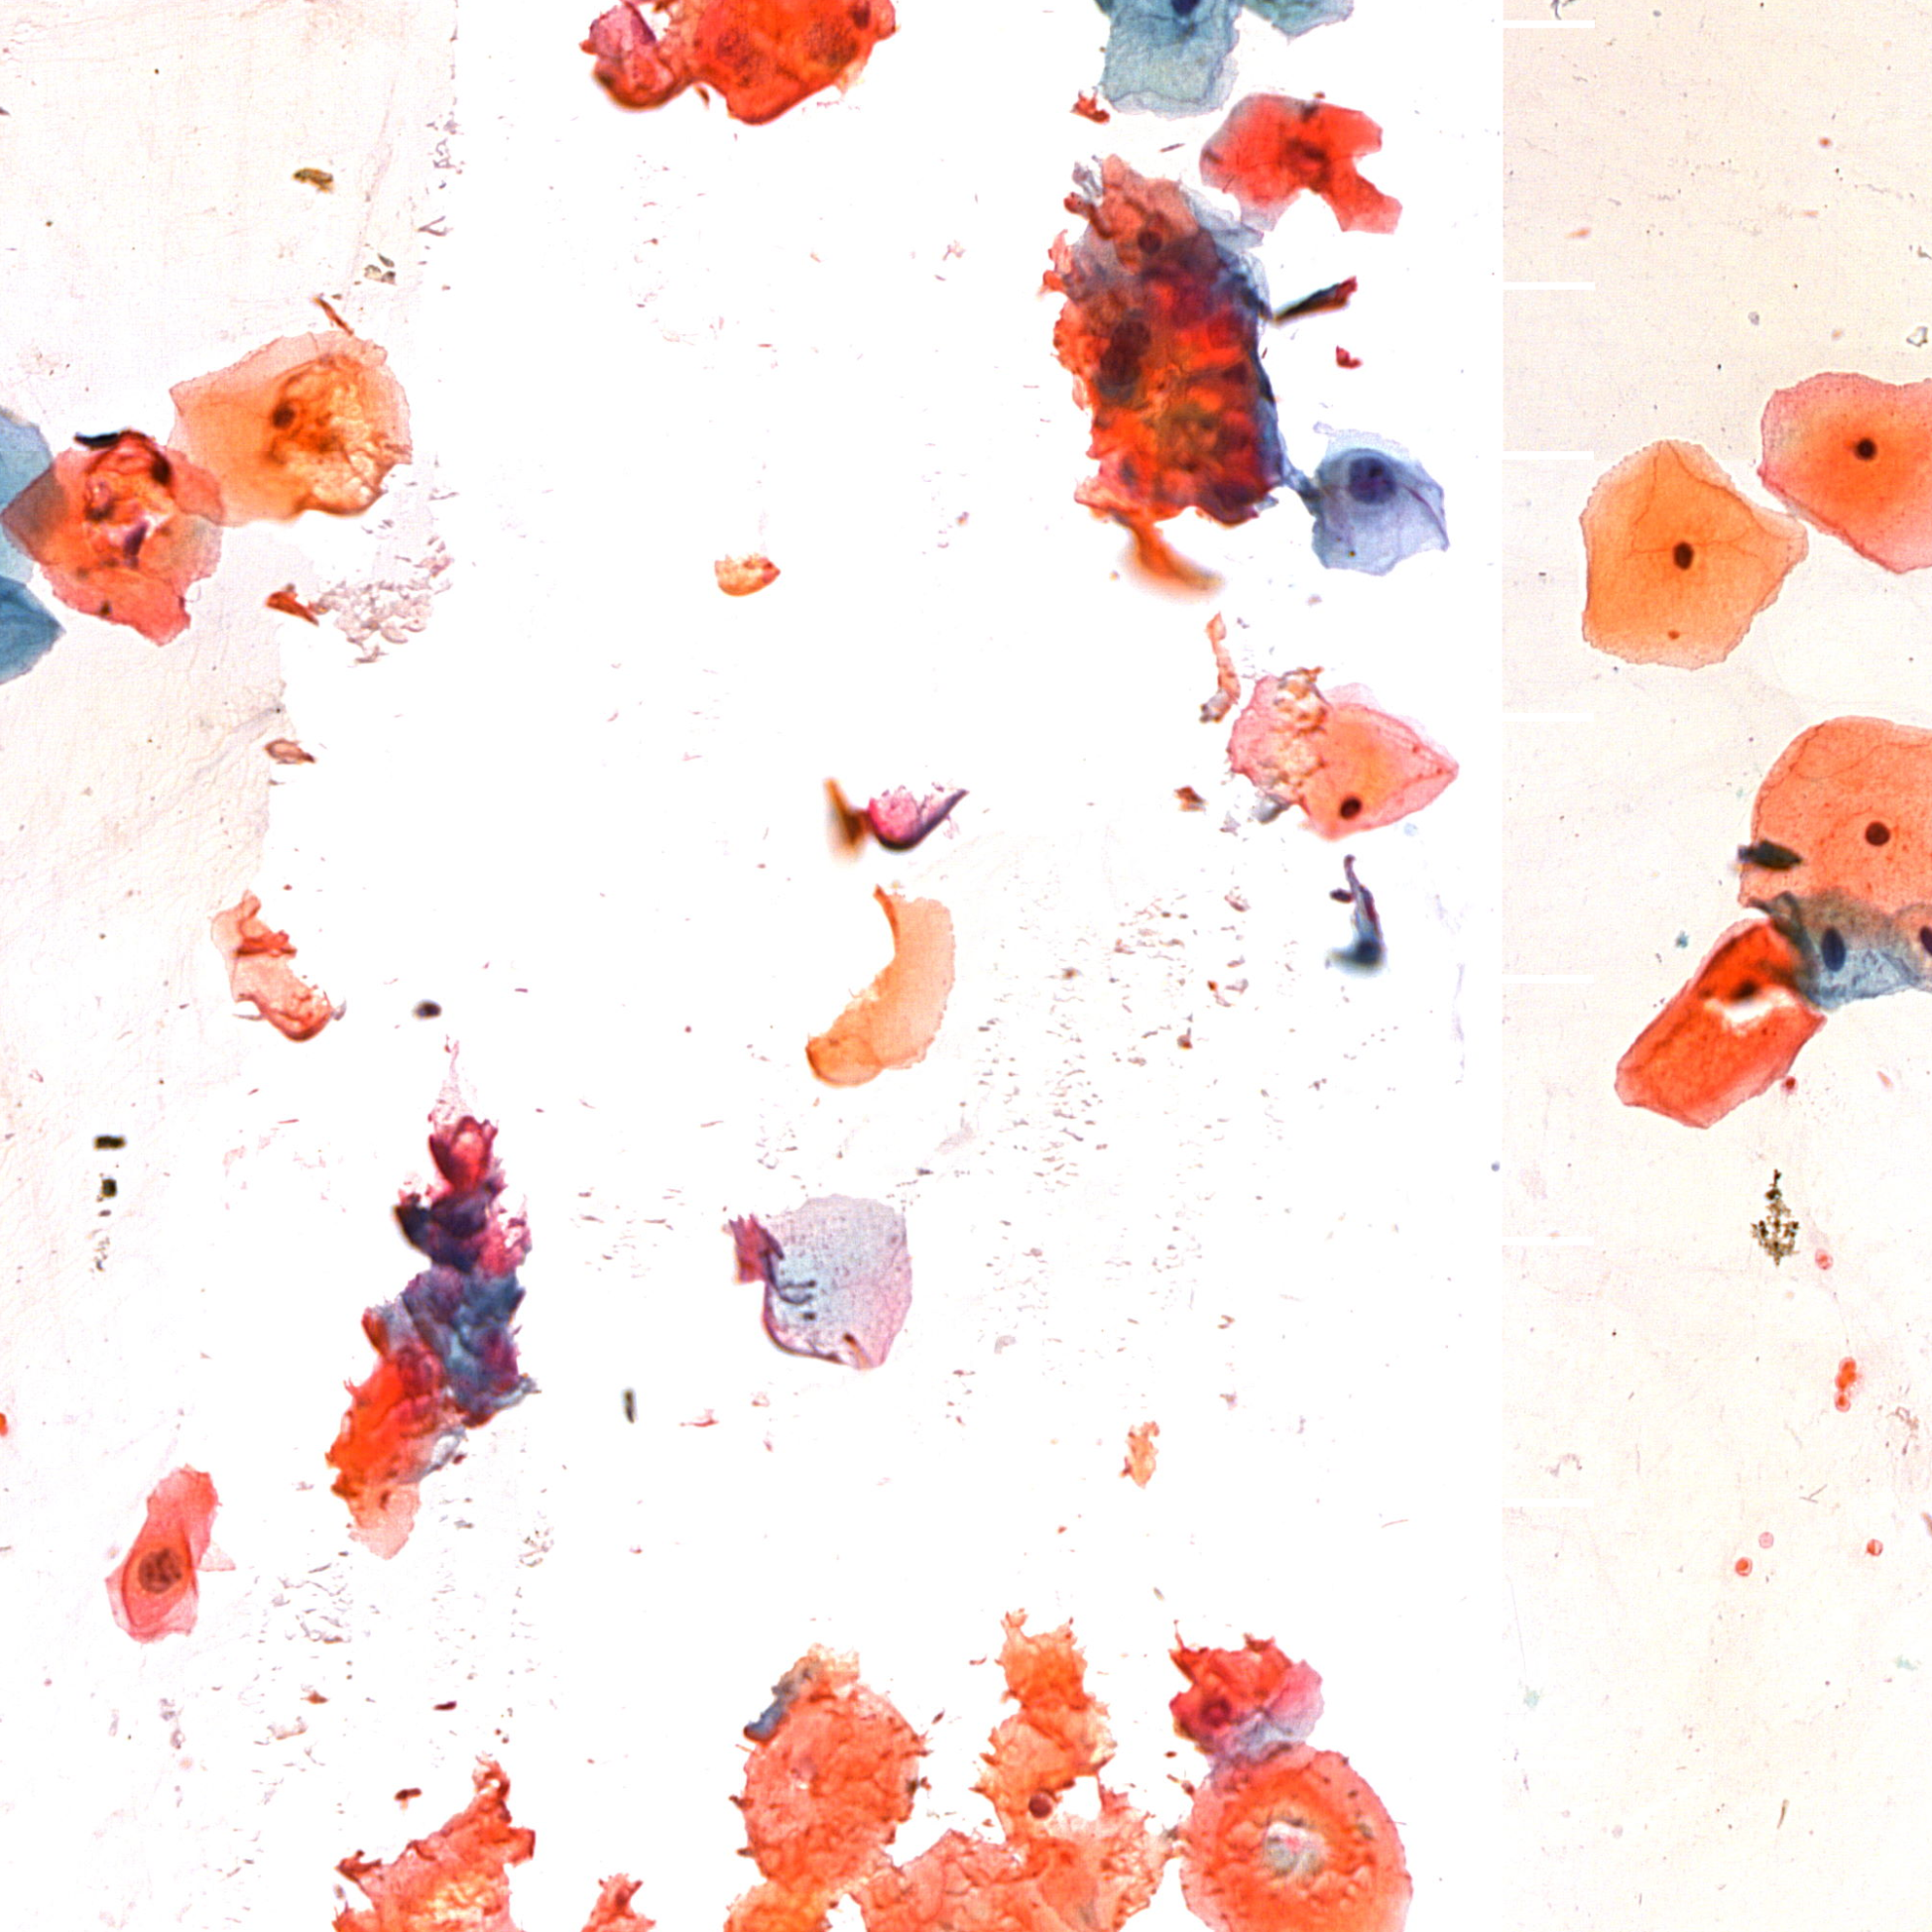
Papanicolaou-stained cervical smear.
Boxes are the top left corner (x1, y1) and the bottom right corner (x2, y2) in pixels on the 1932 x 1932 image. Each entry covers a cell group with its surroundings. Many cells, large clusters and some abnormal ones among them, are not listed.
- x1=984, y1=97, x2=1365, y2=626: abnormal cells (epithelial cell abnormality)
- x1=1663, y1=295, x2=1932, y2=690: normal cells (NILM)
- x1=1215, y1=362, x2=1541, y2=662: abnormal cells (epithelial cell abnormality)
- x1=1138, y1=587, x2=1522, y2=926: normal cells (NILM)